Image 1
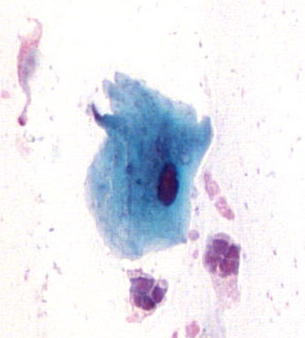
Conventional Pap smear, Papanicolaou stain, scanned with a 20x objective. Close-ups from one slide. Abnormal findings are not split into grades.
Screening result: normal cells (NILM)
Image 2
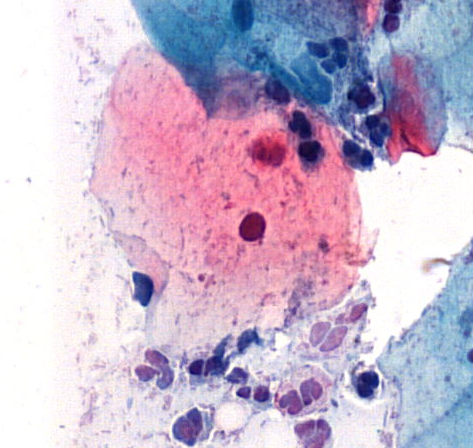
Screening result: normal cells (NILM)
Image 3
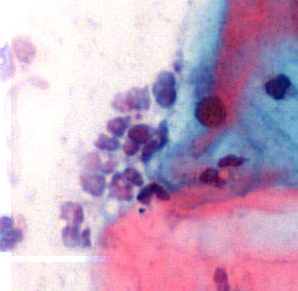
Screening result: normal cells (NILM)